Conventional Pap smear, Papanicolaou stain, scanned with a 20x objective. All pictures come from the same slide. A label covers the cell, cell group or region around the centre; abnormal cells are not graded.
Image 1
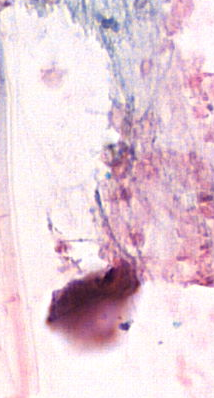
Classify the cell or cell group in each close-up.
Read as not suitable for evaluation.
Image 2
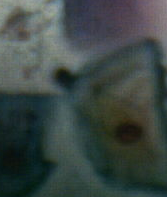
Interpretation: not suitable for evaluation.
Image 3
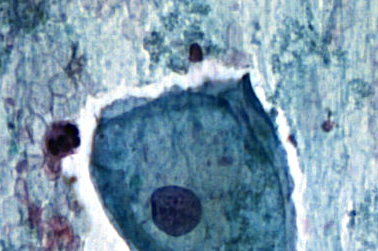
Seen here: epithelial cell abnormality.
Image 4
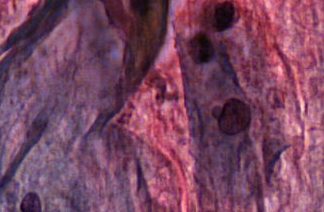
Interpretation: not suitable for evaluation.
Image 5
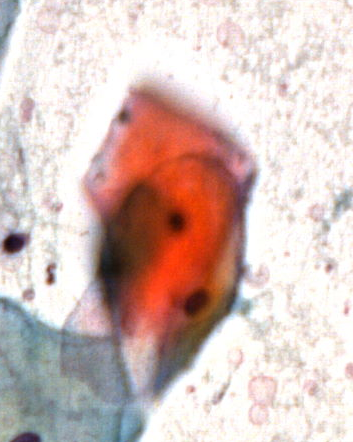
Interpretation: not suitable for evaluation.
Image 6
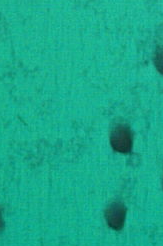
Seen here: not suitable for evaluation.